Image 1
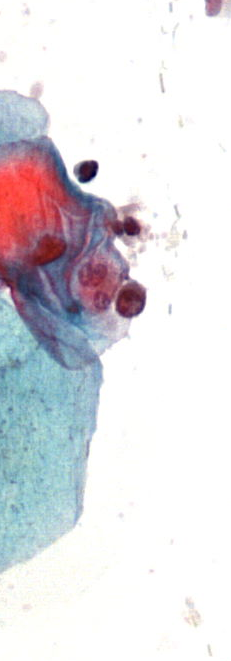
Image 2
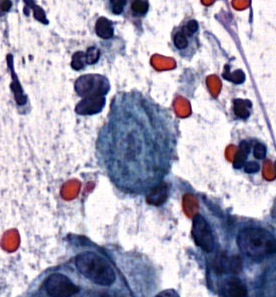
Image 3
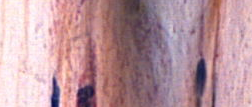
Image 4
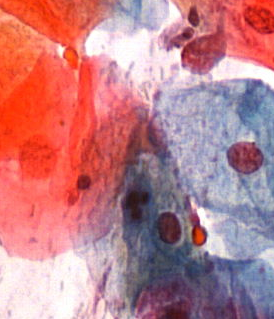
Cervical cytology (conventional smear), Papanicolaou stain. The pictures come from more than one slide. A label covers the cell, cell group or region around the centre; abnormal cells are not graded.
Image 1: normal cells (NILM)
Image 2: not interpretable
Image 3: not interpretable
Image 4: normal cells (NILM)